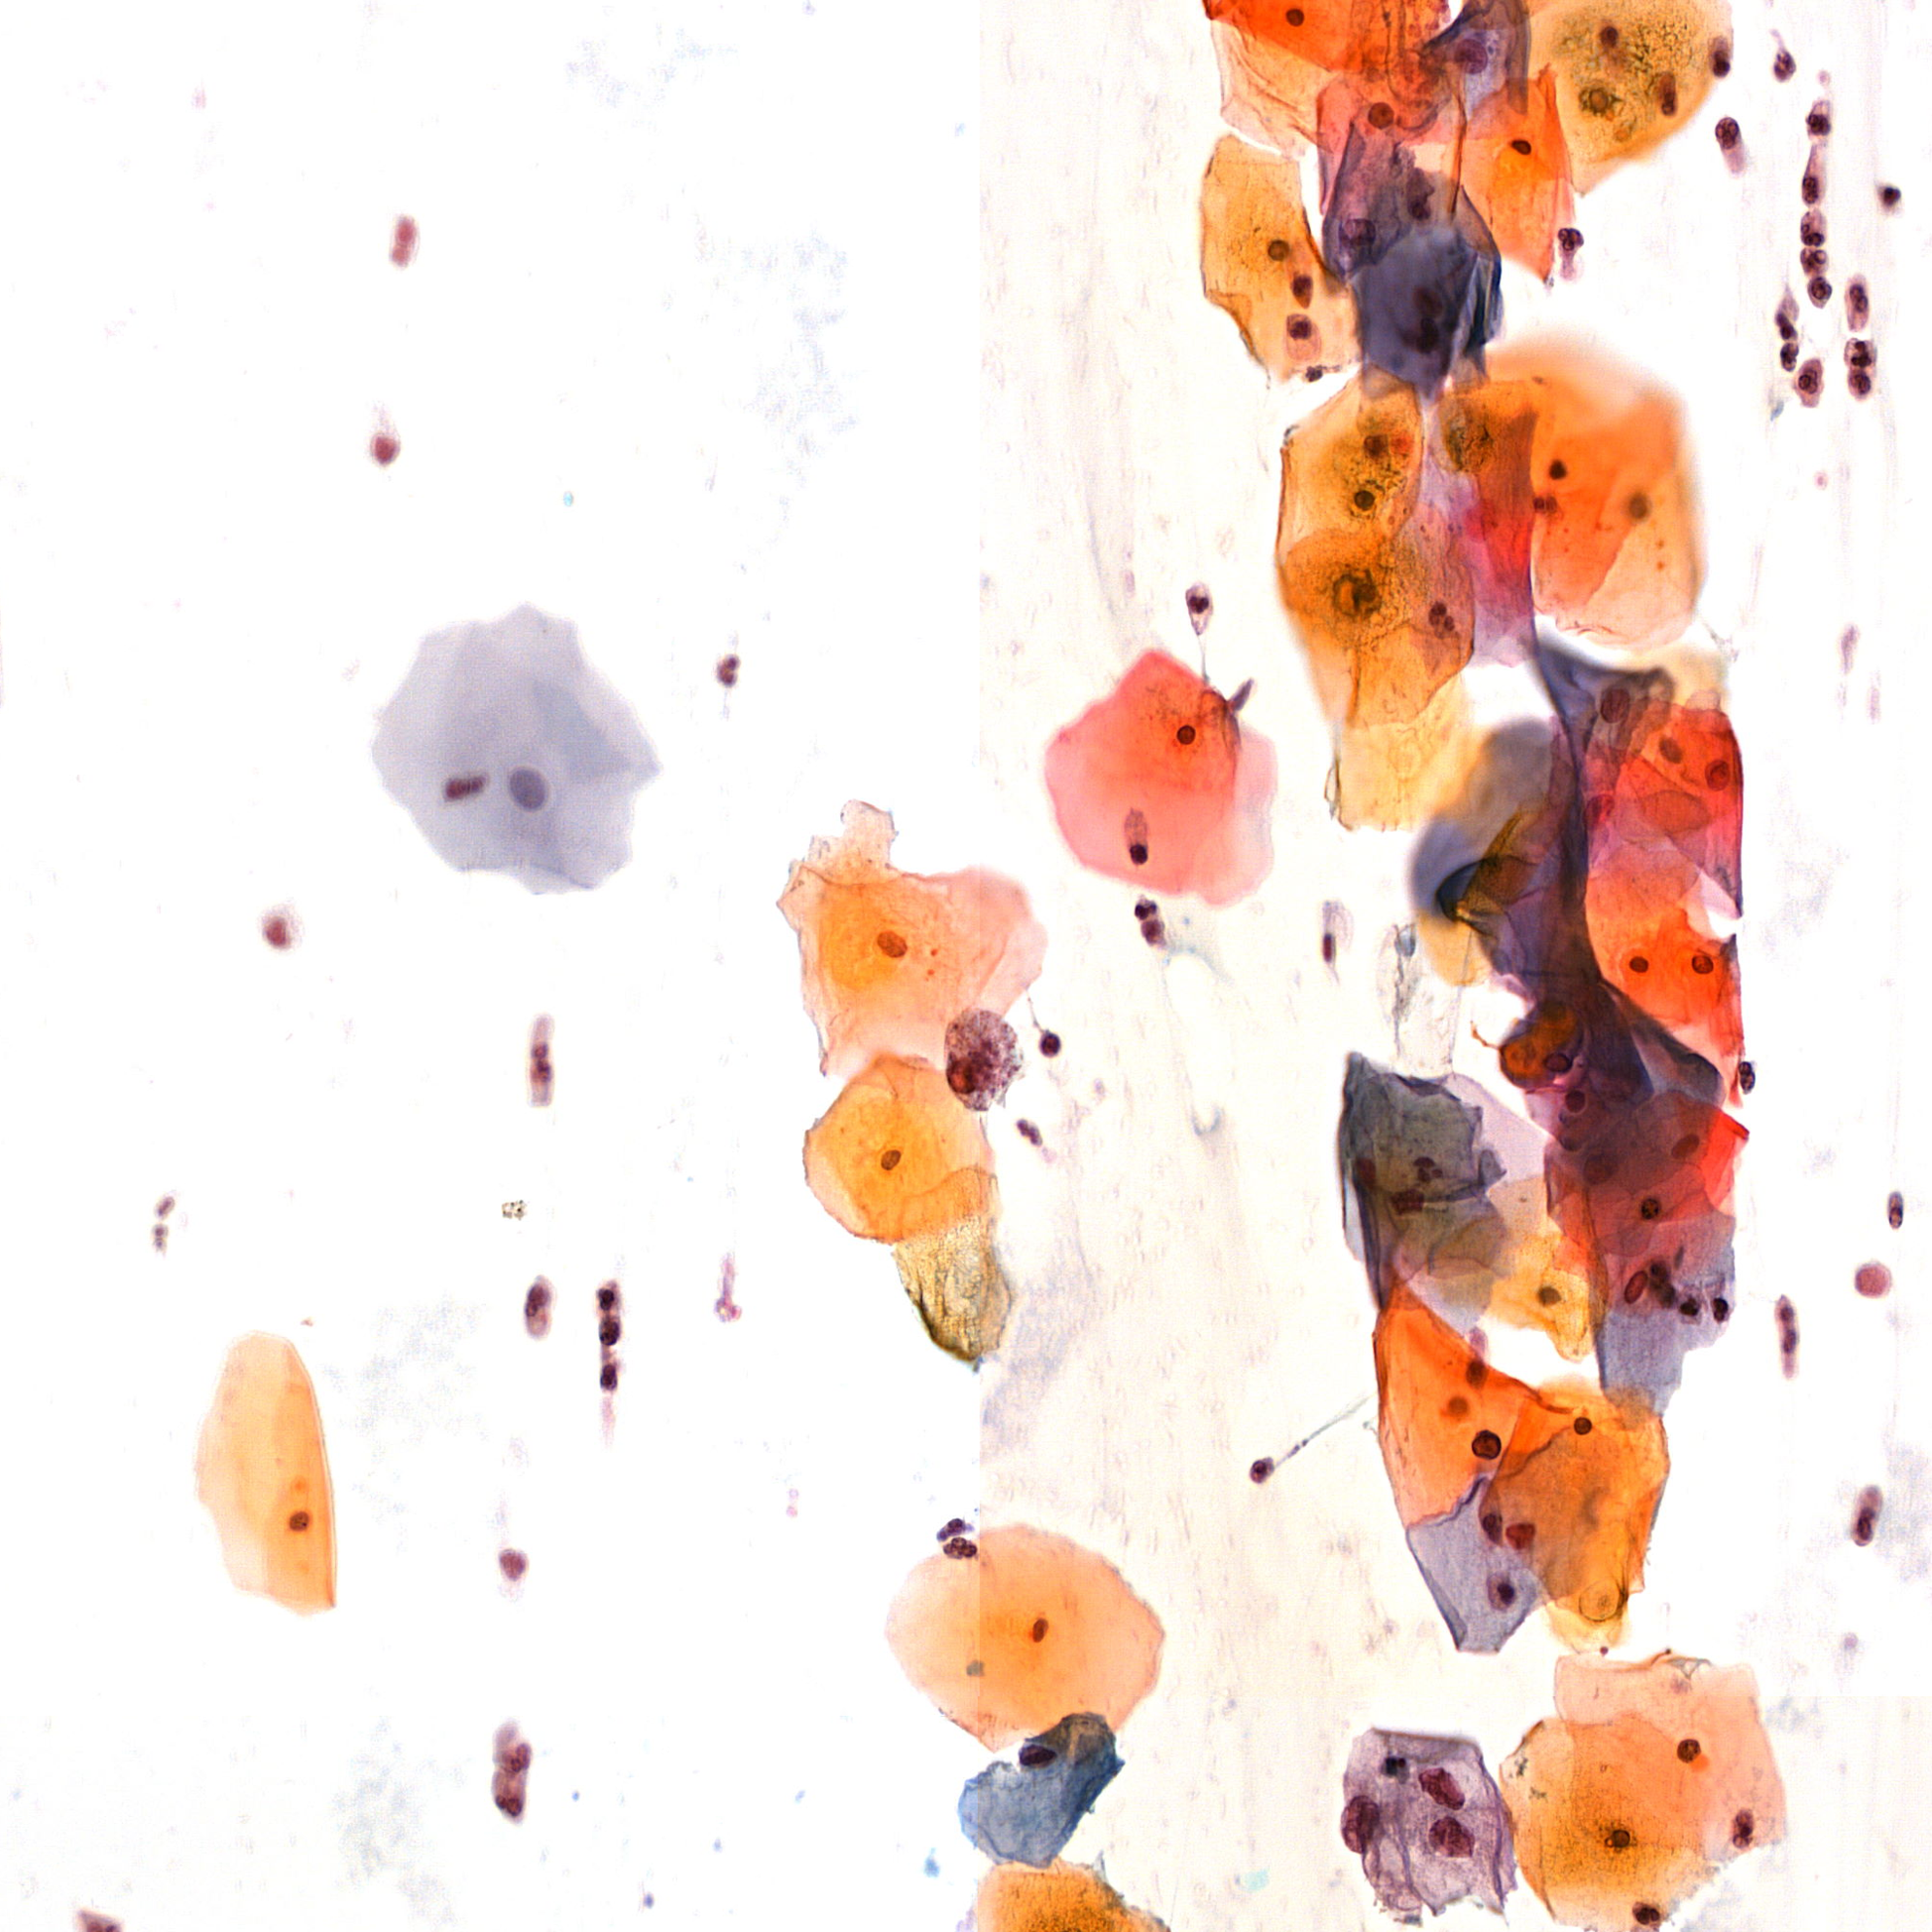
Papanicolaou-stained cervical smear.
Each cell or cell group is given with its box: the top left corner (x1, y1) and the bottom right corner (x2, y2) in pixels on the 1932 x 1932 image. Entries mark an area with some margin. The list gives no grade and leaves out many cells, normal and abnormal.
1. Abnormal epithelial cells: x1=1249, y1=1638, x2=1616, y2=1932